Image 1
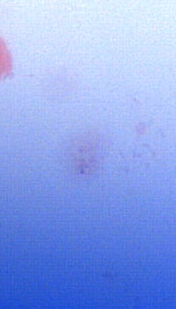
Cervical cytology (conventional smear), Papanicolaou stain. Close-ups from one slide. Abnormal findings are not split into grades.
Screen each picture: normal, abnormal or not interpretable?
Read as not suitable for evaluation.
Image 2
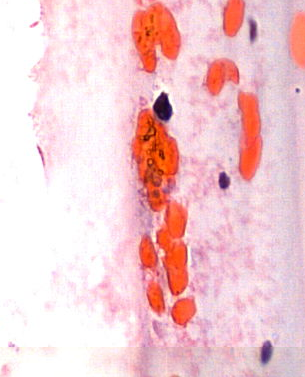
Read as not suitable for evaluation.
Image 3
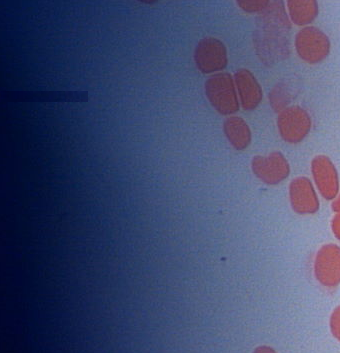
Seen here: not suitable for evaluation.
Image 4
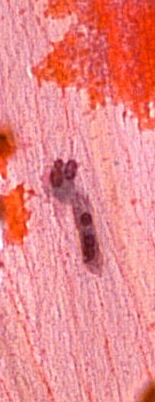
Read as not suitable for evaluation.